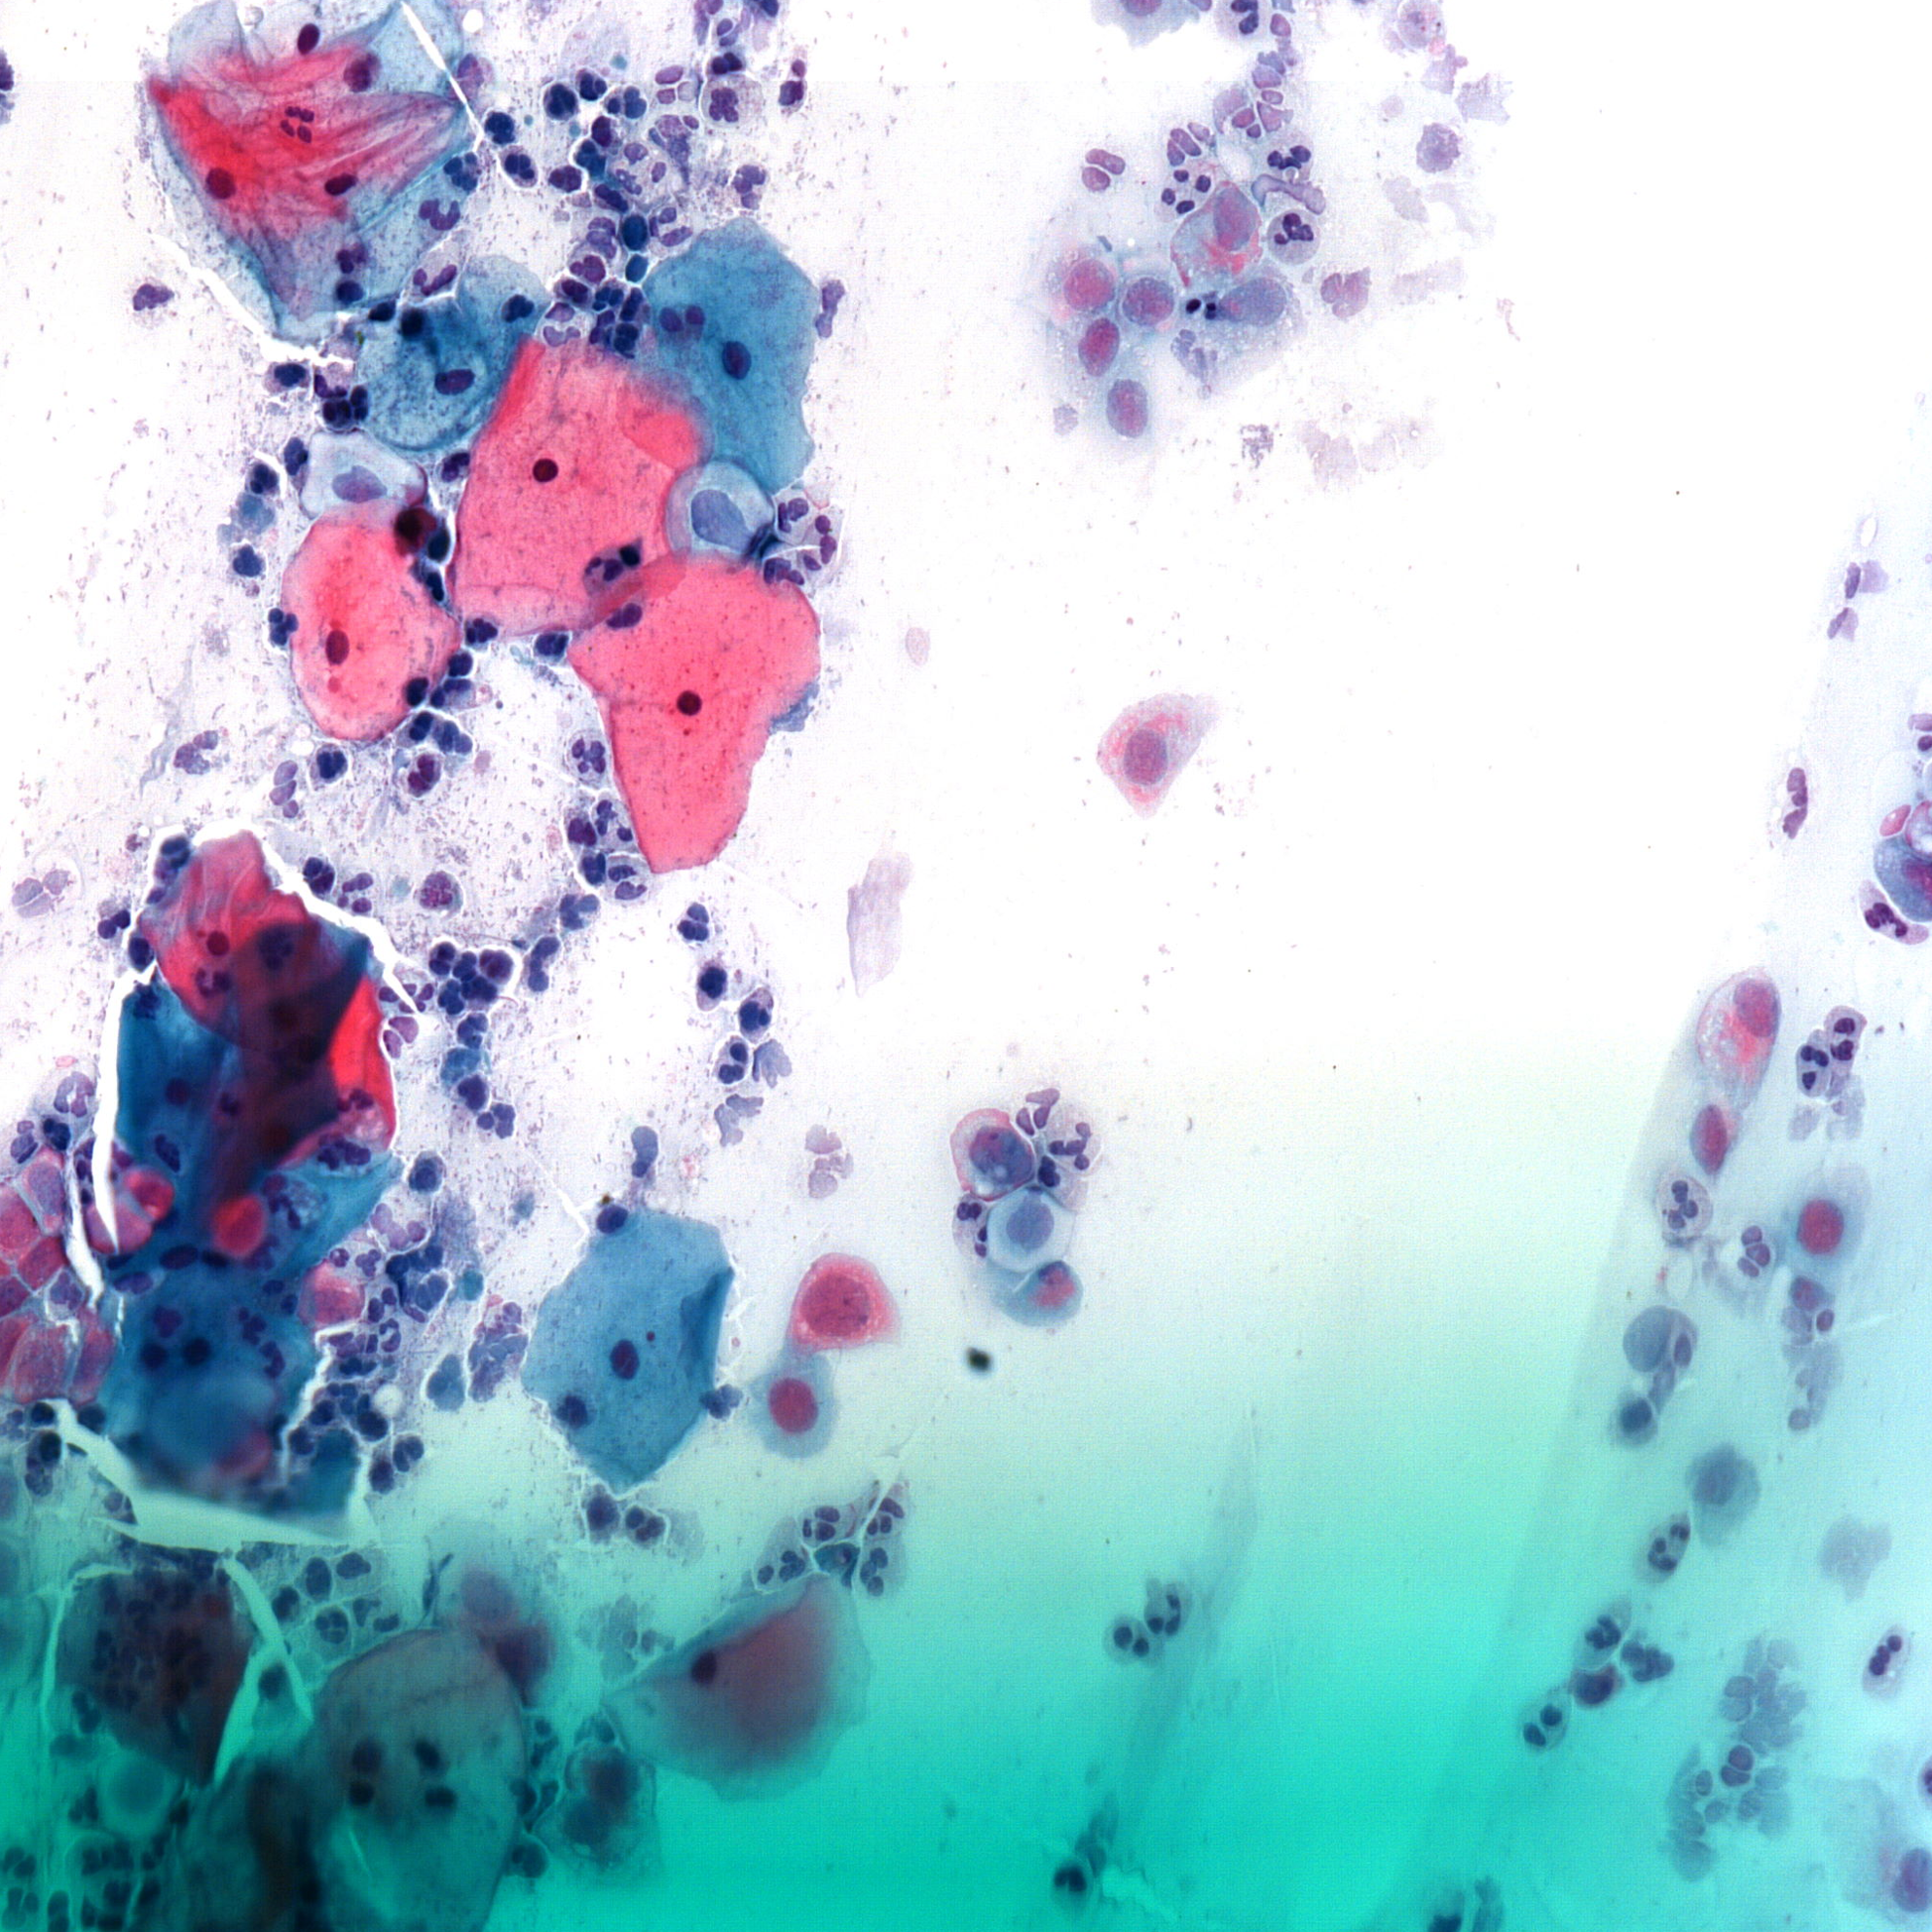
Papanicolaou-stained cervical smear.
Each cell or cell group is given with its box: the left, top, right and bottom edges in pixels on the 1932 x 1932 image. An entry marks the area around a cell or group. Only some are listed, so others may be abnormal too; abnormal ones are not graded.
Abnormal cells (epithelial cell abnormality): left=1158, top=193, right=1366, bottom=407; left=1029, top=195, right=1264, bottom=434